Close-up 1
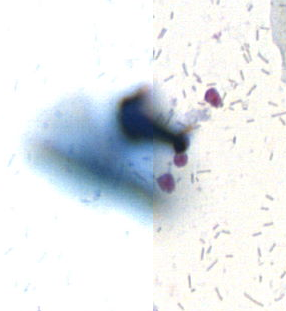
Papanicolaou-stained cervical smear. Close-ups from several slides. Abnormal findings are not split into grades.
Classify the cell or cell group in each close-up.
Interpretation: not suitable for evaluation.
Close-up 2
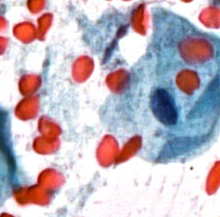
Normal, NILM.
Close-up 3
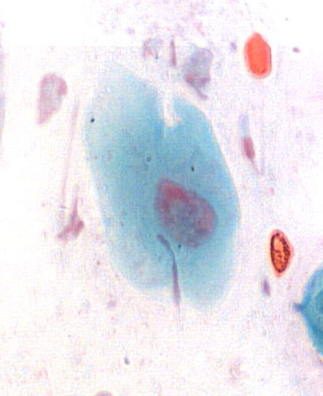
Read as abnormal cells (epithelial cell abnormality).
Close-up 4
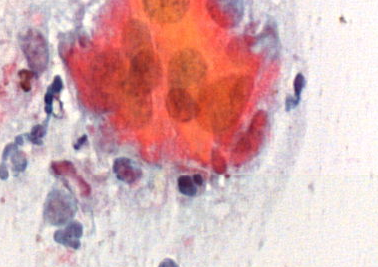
Interpretation: abnormal cells (epithelial cell abnormality).